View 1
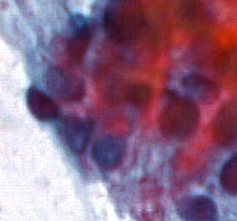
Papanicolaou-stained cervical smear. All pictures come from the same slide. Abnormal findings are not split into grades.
Screening result: abnormal cells (epithelial cell abnormality)
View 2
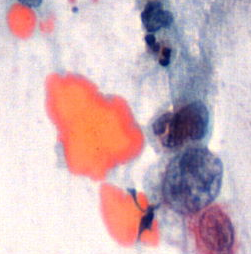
Screening result: abnormal cells (epithelial cell abnormality)
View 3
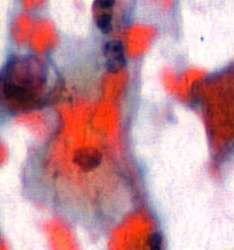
Screening result: abnormal cells (epithelial cell abnormality)
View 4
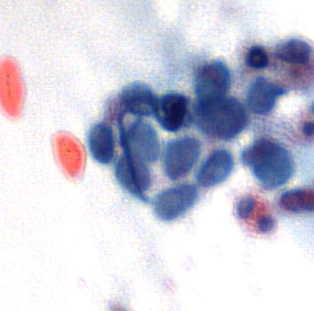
Screening result: abnormal cells (epithelial cell abnormality)
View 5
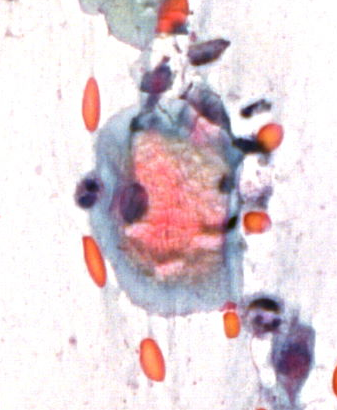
Screening result: abnormal cells (epithelial cell abnormality)
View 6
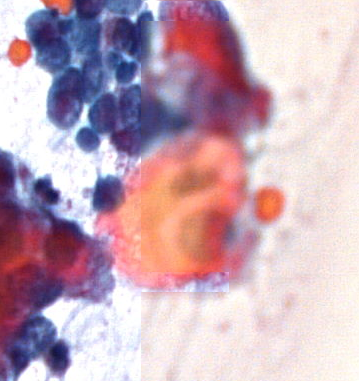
Screening result: abnormal cells (epithelial cell abnormality)
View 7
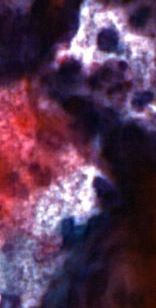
Screening result: unsuitable for assessment
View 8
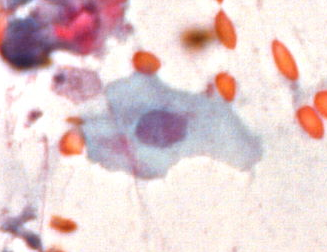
Screening result: abnormal cells (epithelial cell abnormality)